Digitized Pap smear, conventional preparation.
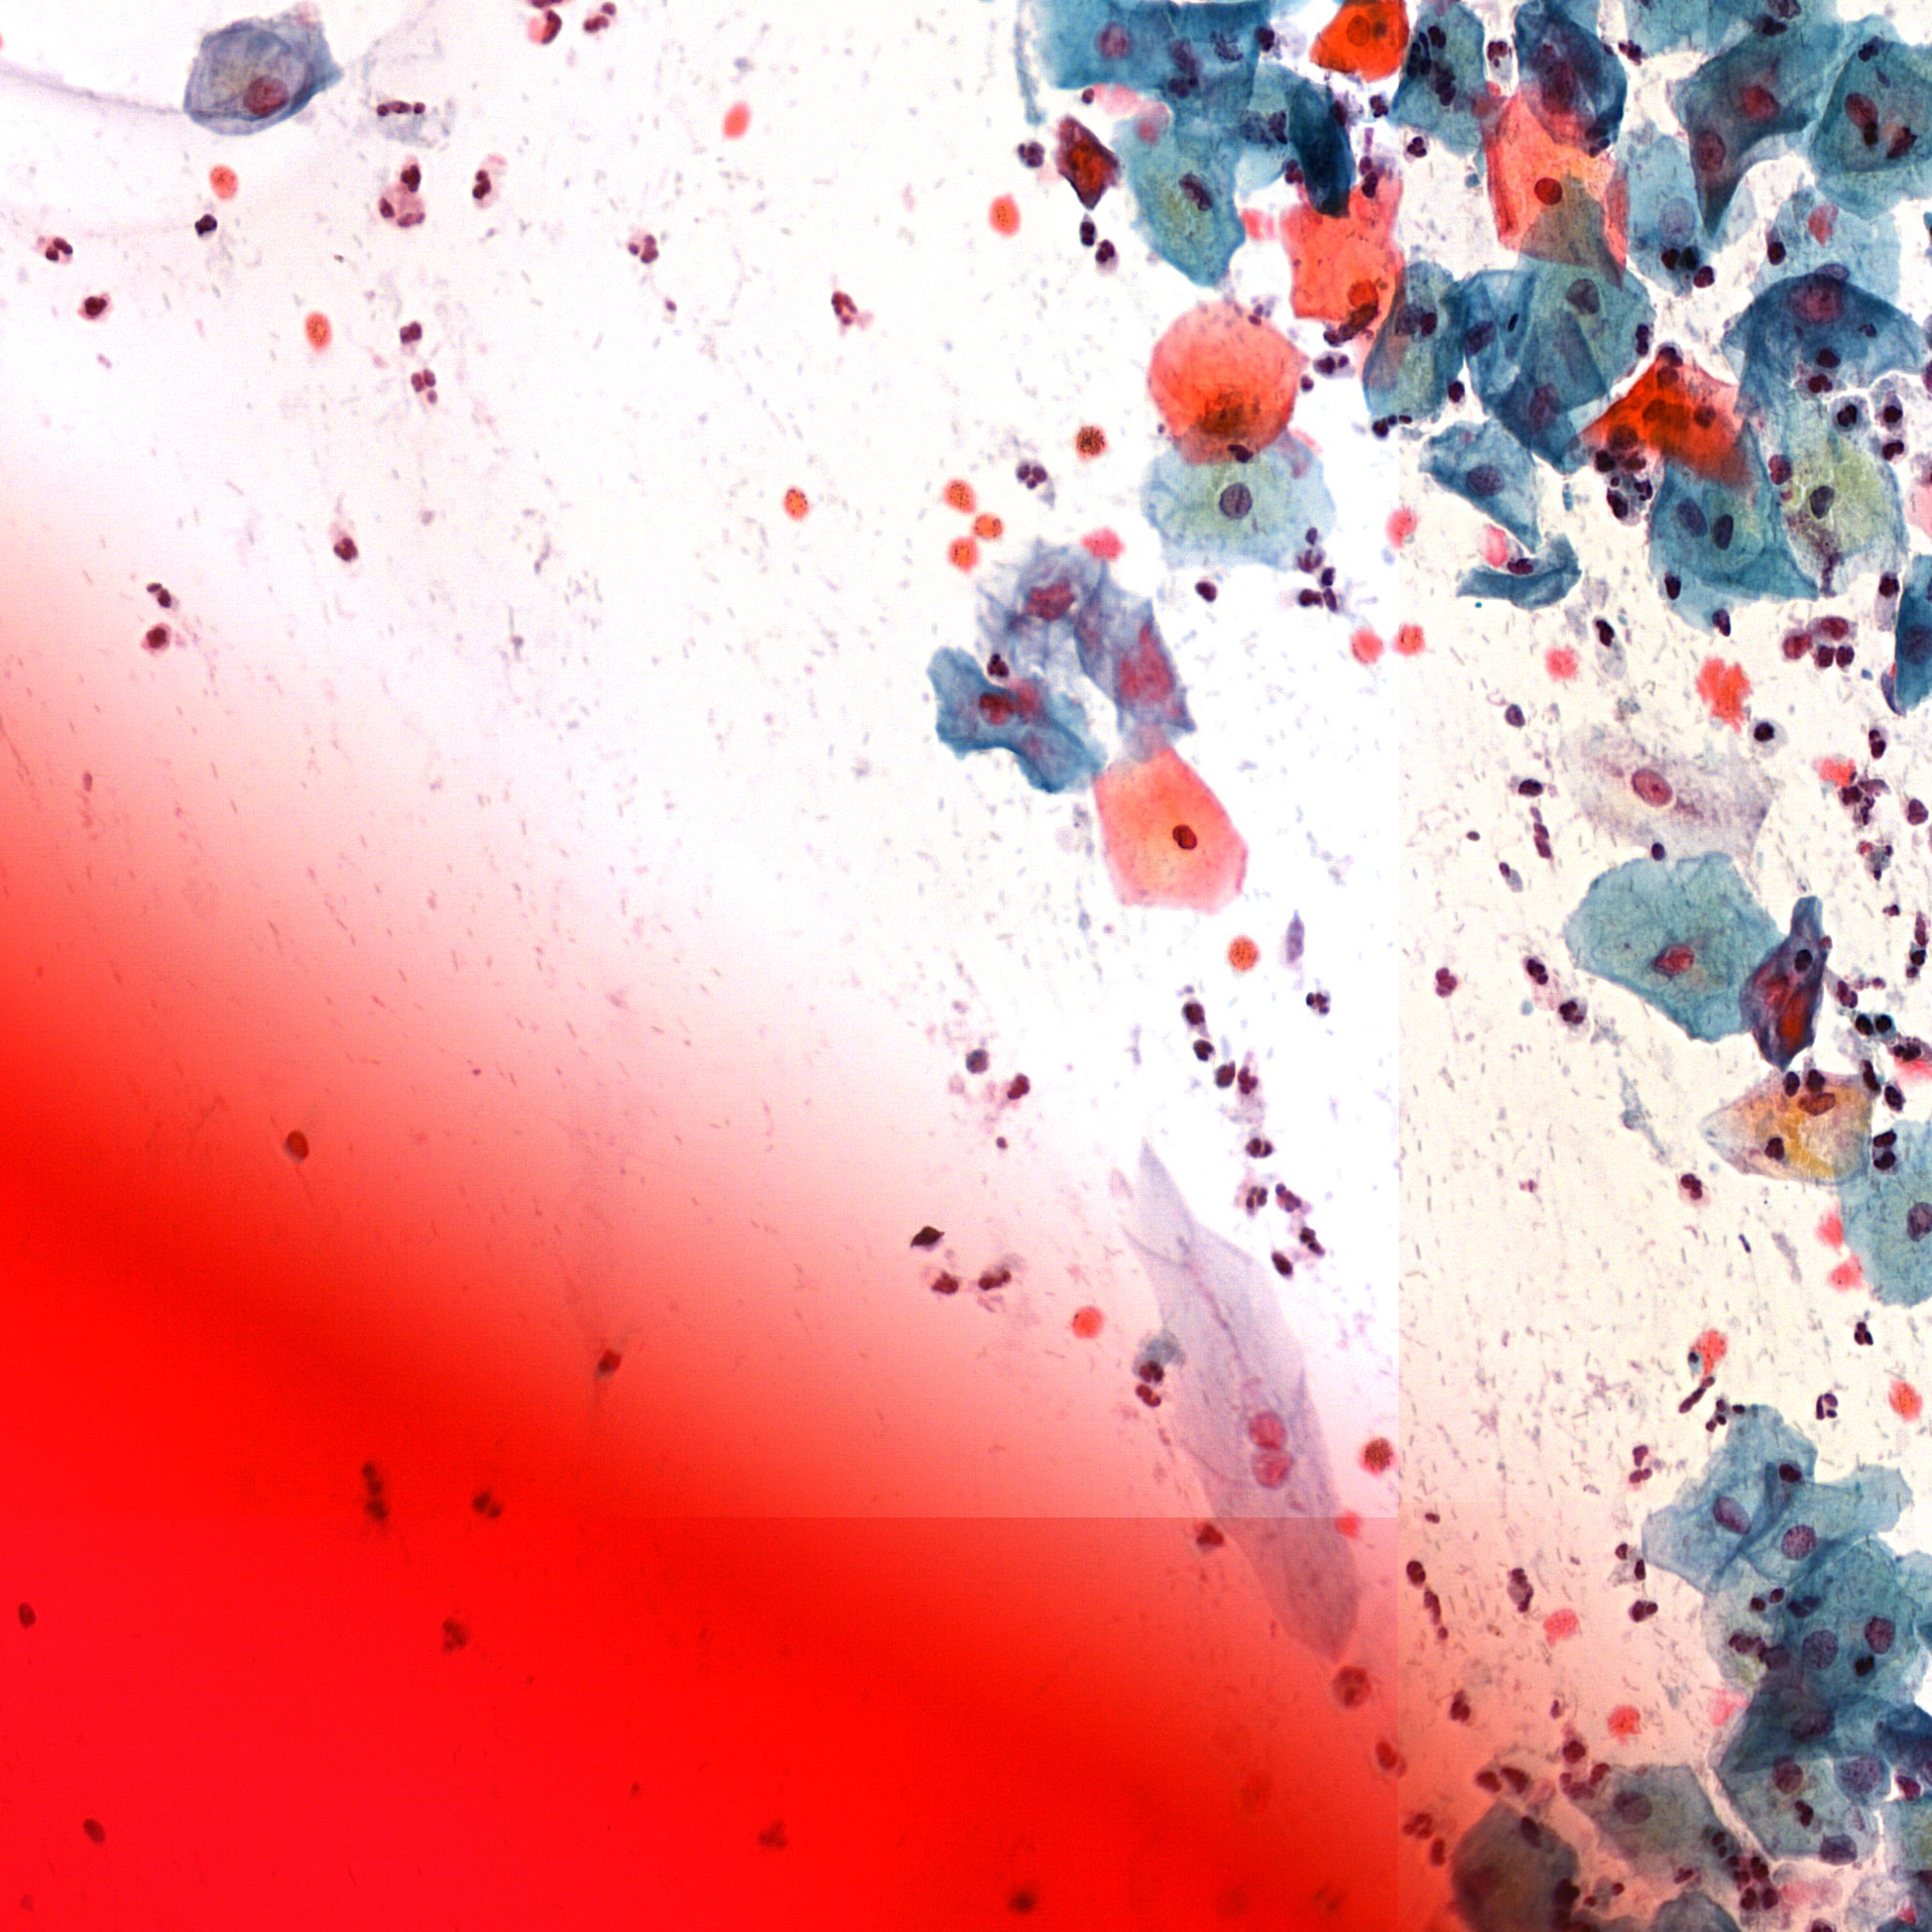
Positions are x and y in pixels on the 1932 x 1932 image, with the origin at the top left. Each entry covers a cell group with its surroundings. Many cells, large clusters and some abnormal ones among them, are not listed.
Negative for intraepithelial lesion or malignancy (NILM): x=259, y=62; x=1453, y=71; x=1241, y=493; x=1742, y=532; x=1693, y=944; x=1268, y=1491
Not suitable for evaluation: x=1627, y=1928